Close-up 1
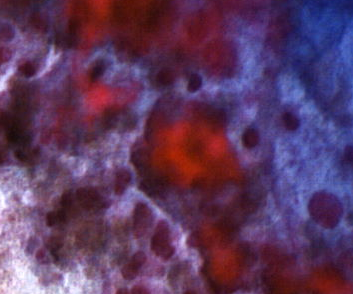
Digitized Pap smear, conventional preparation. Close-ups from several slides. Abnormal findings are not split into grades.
Read as not interpretable.
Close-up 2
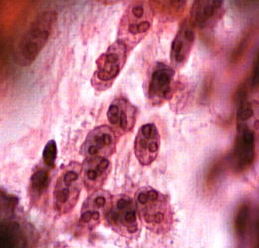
Classified as not interpretable.
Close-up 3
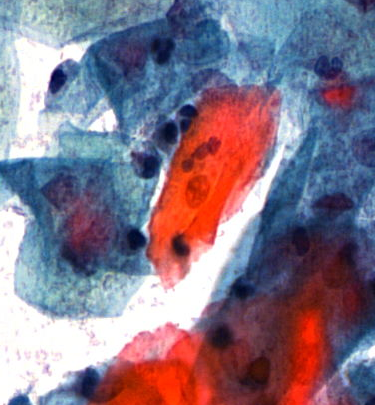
Normal cells (NILM).
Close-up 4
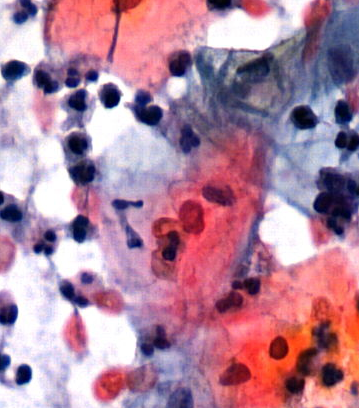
Read as normal cells (NILM).